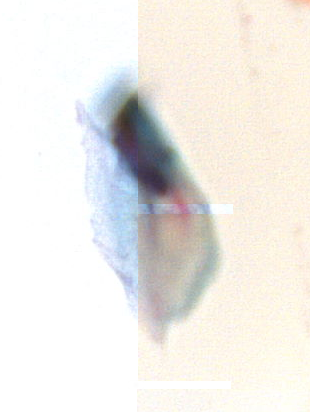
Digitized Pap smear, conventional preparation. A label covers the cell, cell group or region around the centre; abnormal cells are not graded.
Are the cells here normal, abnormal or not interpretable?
Classified as not interpretable.